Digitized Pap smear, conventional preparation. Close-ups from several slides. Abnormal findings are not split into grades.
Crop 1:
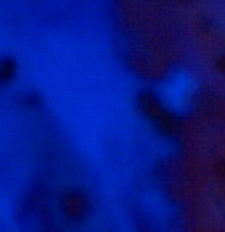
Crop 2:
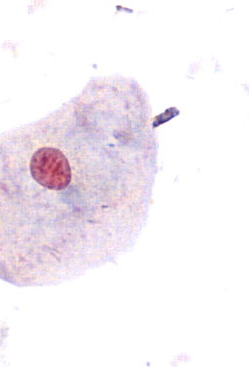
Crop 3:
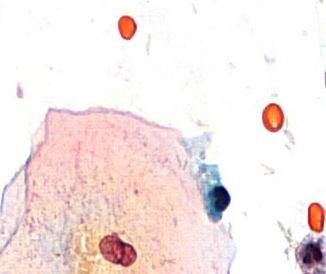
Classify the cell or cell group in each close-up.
Crop 1: not suitable for evaluation
Crop 2: no epithelial abnormality (NILM)
Crop 3: not suitable for evaluation